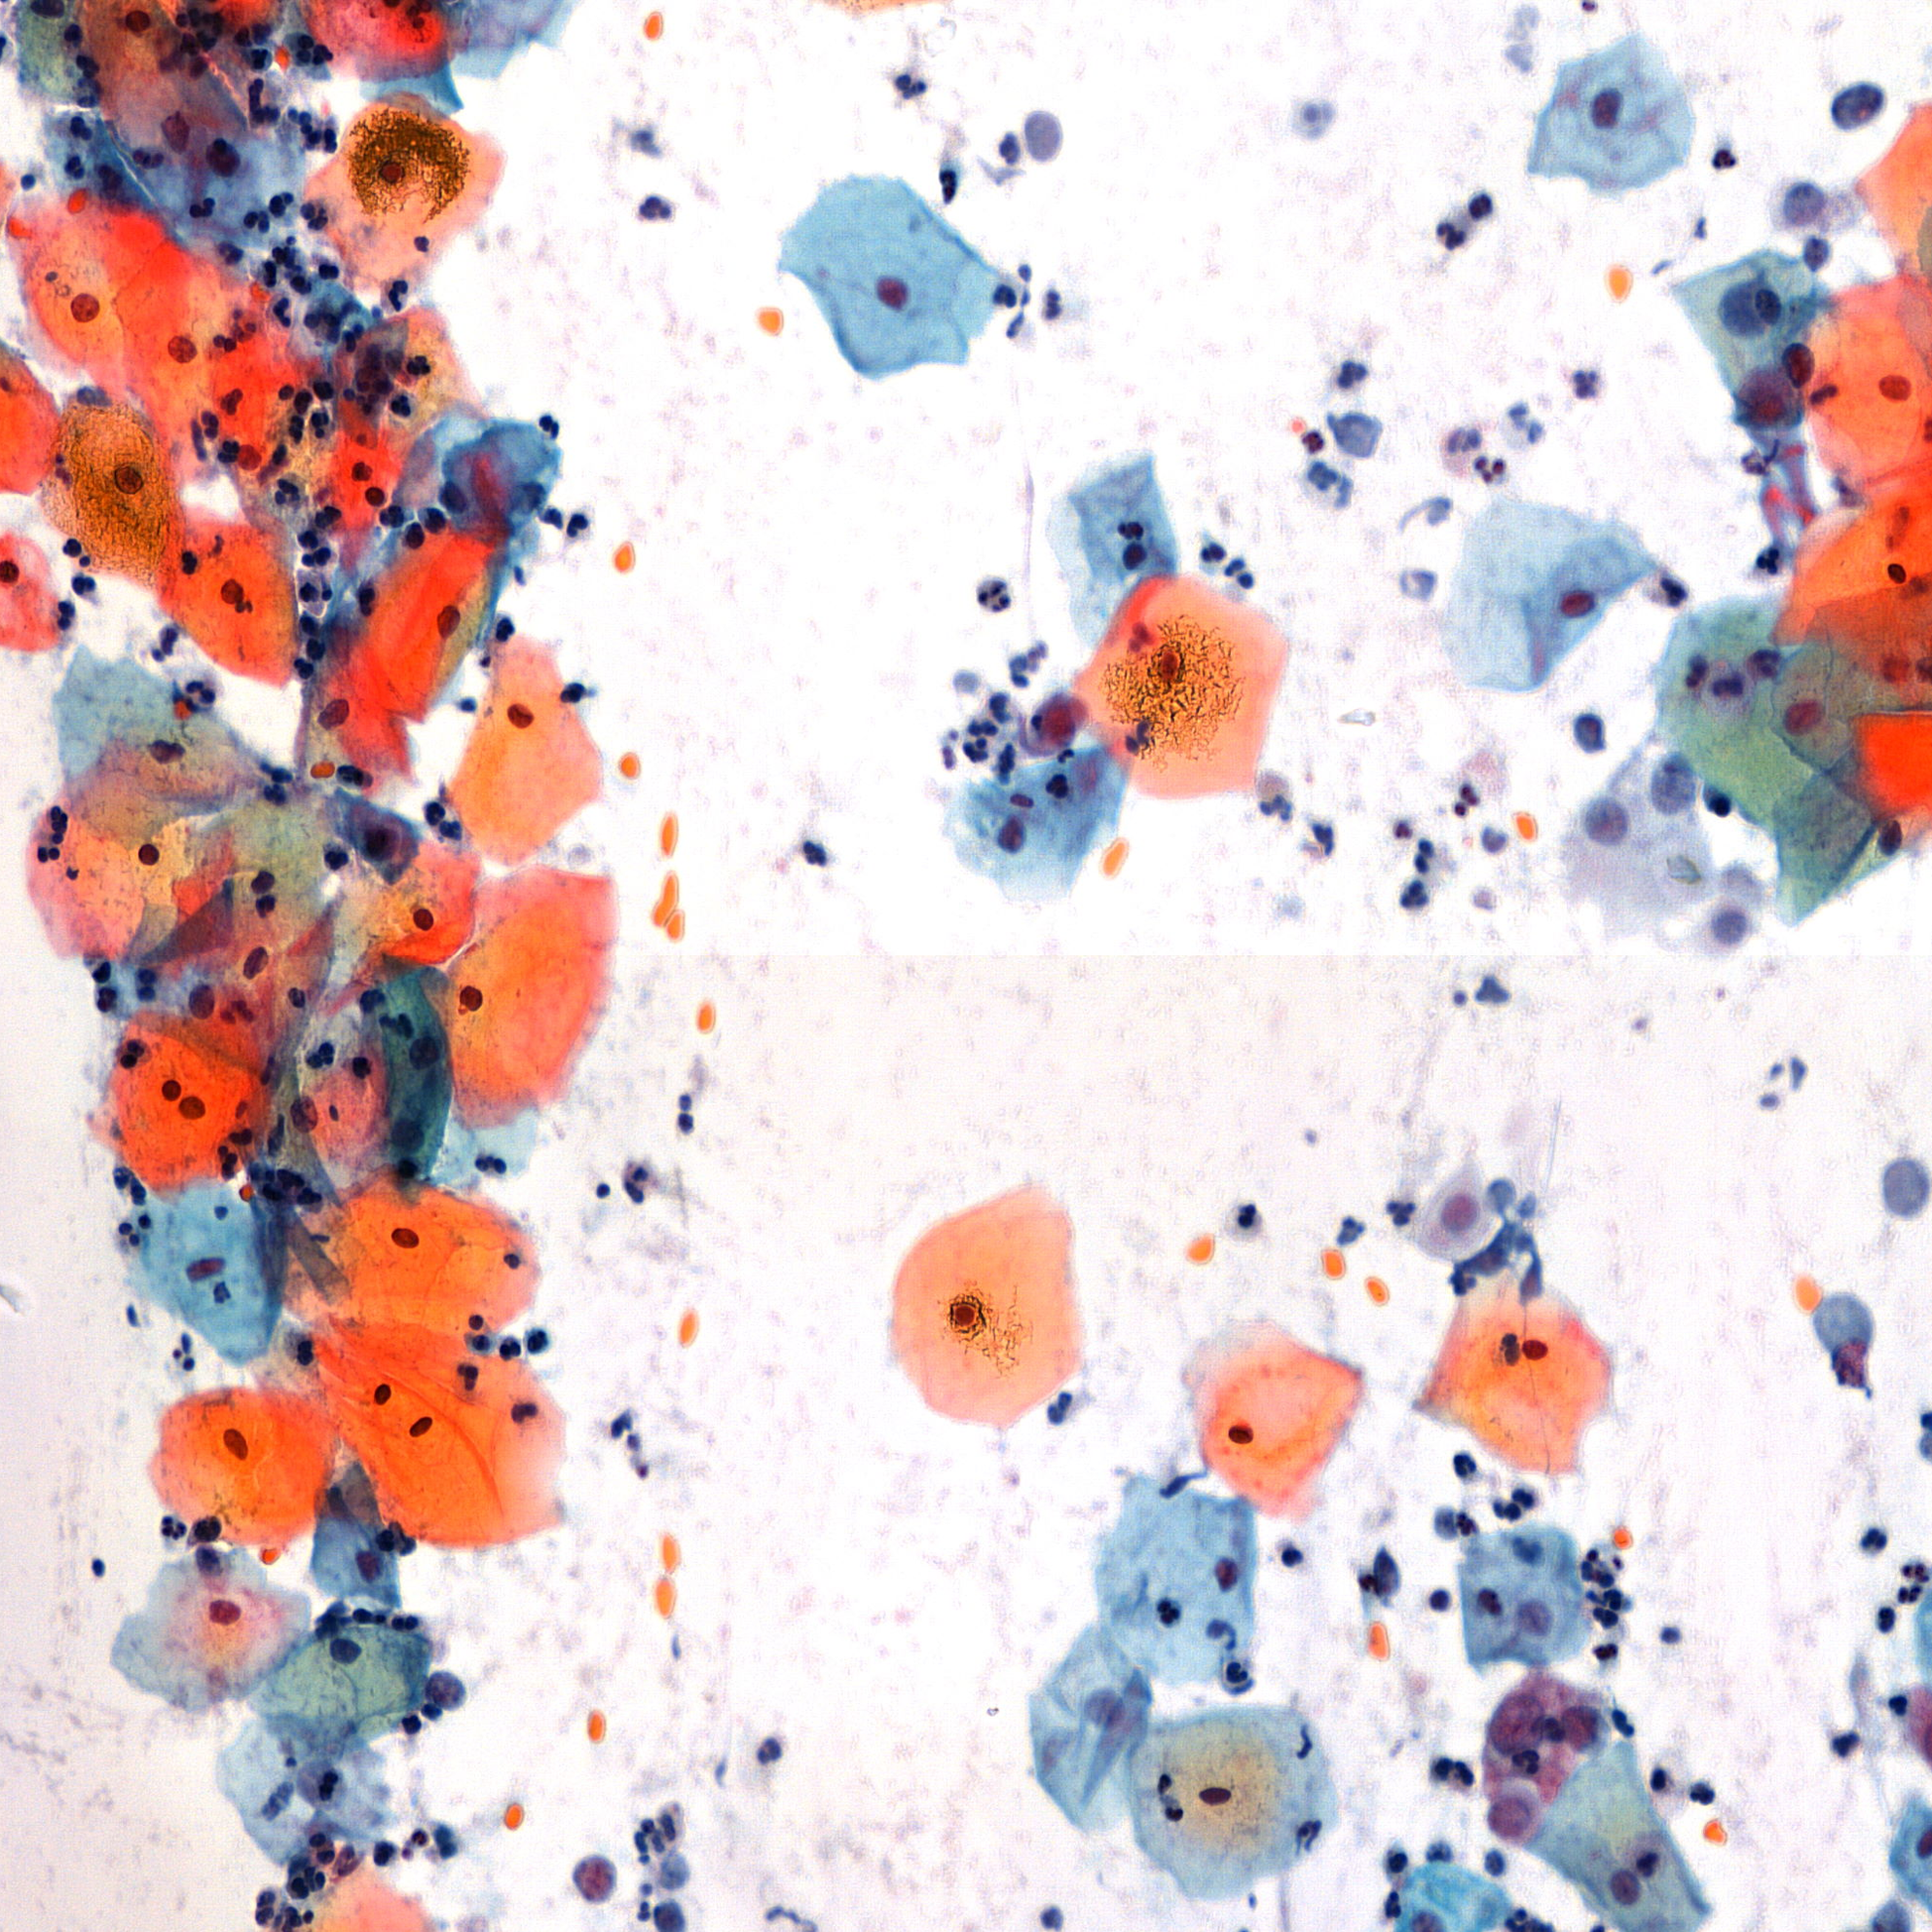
Conventional Pap smear, Papanicolaou stain, scanned with a 20x objective.
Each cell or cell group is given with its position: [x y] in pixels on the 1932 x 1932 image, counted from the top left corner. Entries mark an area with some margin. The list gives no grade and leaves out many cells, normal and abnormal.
Normal cells (NILM) at [1613 112]
Normal cells (NILM) at [894 276]
Normal cells (NILM) at [1758 345]
Normal cells (NILM) at [178 754]
Normal cells (NILM) at [1042 814]
Not interpretable at [1638 844]
Normal cells (NILM) at [238 1271]
Not interpretable at [1532 1597]
Not interpretable at [1591 1761]